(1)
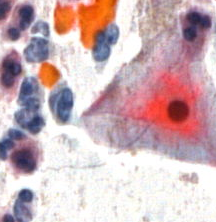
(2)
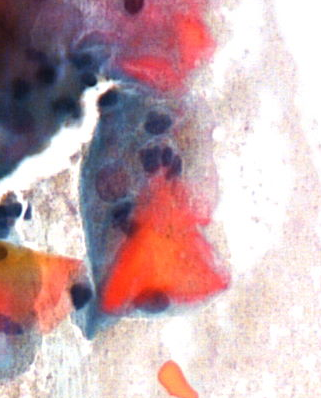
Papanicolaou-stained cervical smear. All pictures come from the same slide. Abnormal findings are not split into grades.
Image 1: normal cells (NILM)
Image 2: normal cells (NILM)